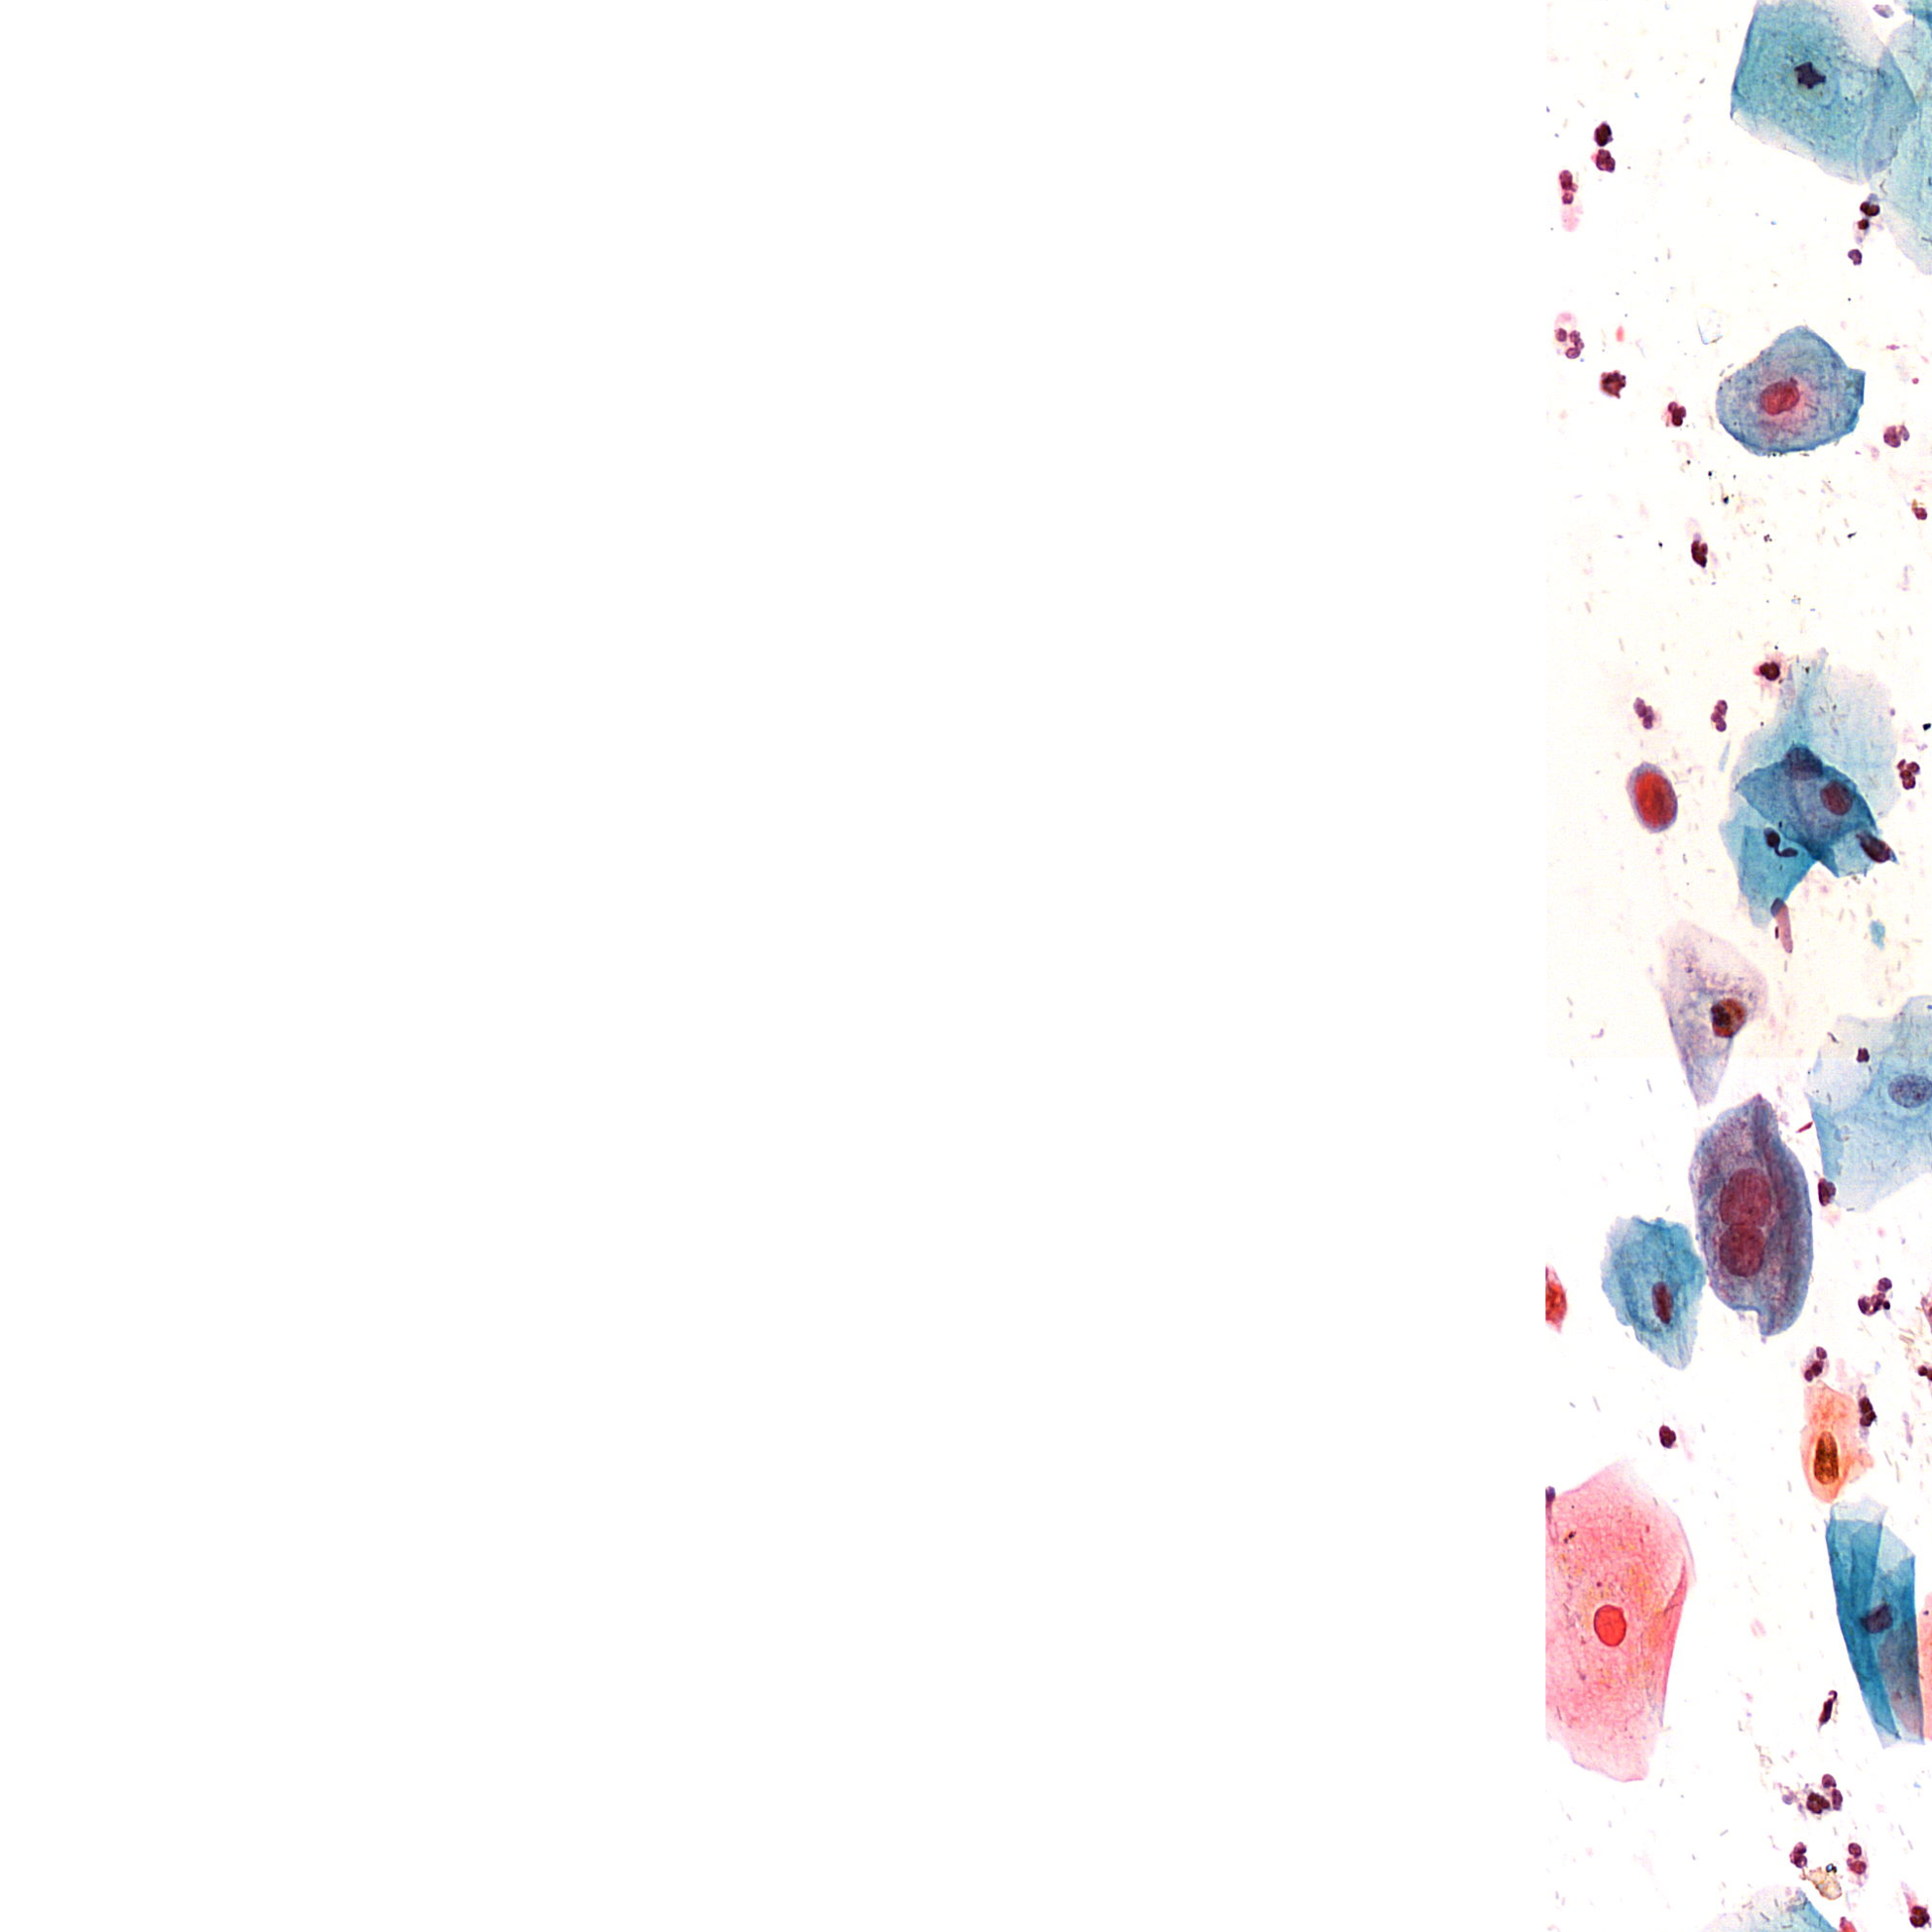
Conventional Pap smear, Papanicolaou stain, scanned with a 20x objective.
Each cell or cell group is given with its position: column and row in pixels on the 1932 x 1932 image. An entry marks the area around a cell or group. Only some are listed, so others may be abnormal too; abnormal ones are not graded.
Abnormal epithelial cells: column 1875, row 1112
Normal, NILM: column 1791, row 391; column 1799, row 795; column 1714, row 1006; column 1866, row 1415; column 1616, row 1616; column 1884, row 1644